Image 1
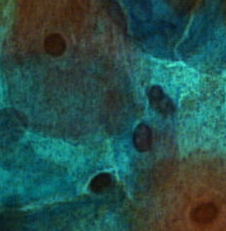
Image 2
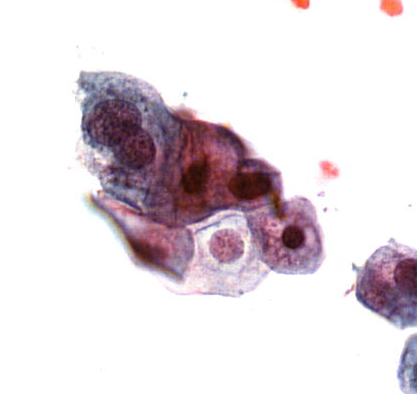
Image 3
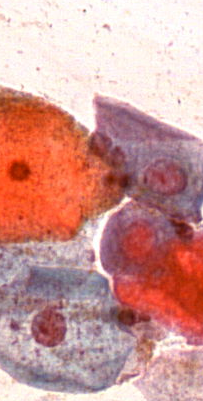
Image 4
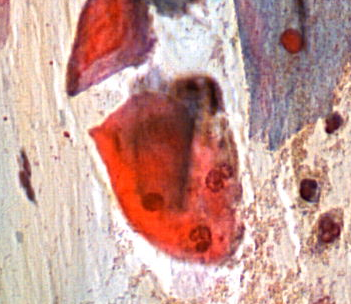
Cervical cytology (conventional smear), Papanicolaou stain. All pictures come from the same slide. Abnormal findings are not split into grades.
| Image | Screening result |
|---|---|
| 1 | normal, NILM |
| 2 | abnormal epithelial cells |
| 3 | normal, NILM |
| 4 | normal, NILM |